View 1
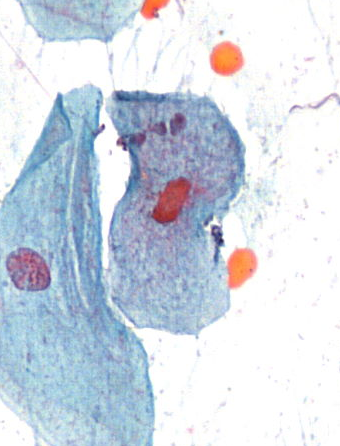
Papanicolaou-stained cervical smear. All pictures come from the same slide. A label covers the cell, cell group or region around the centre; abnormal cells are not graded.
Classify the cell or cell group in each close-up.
Seen here: normal cells (NILM).
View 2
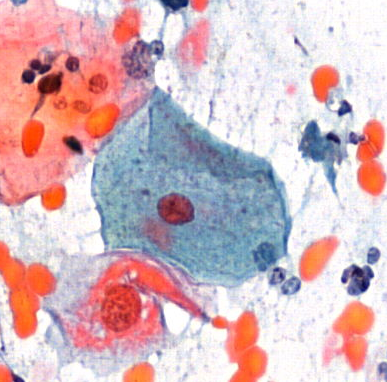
Seen here: normal cells (NILM).
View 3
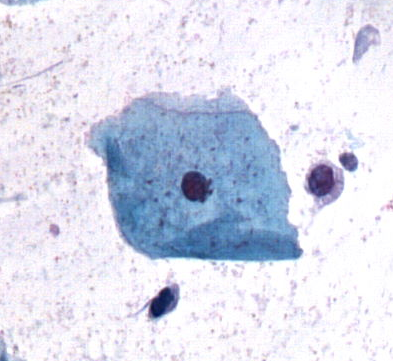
Normal cells (NILM).
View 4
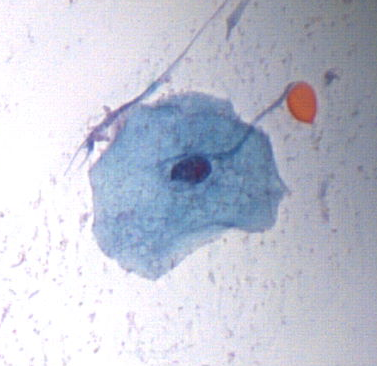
Seen here: normal cells (NILM).